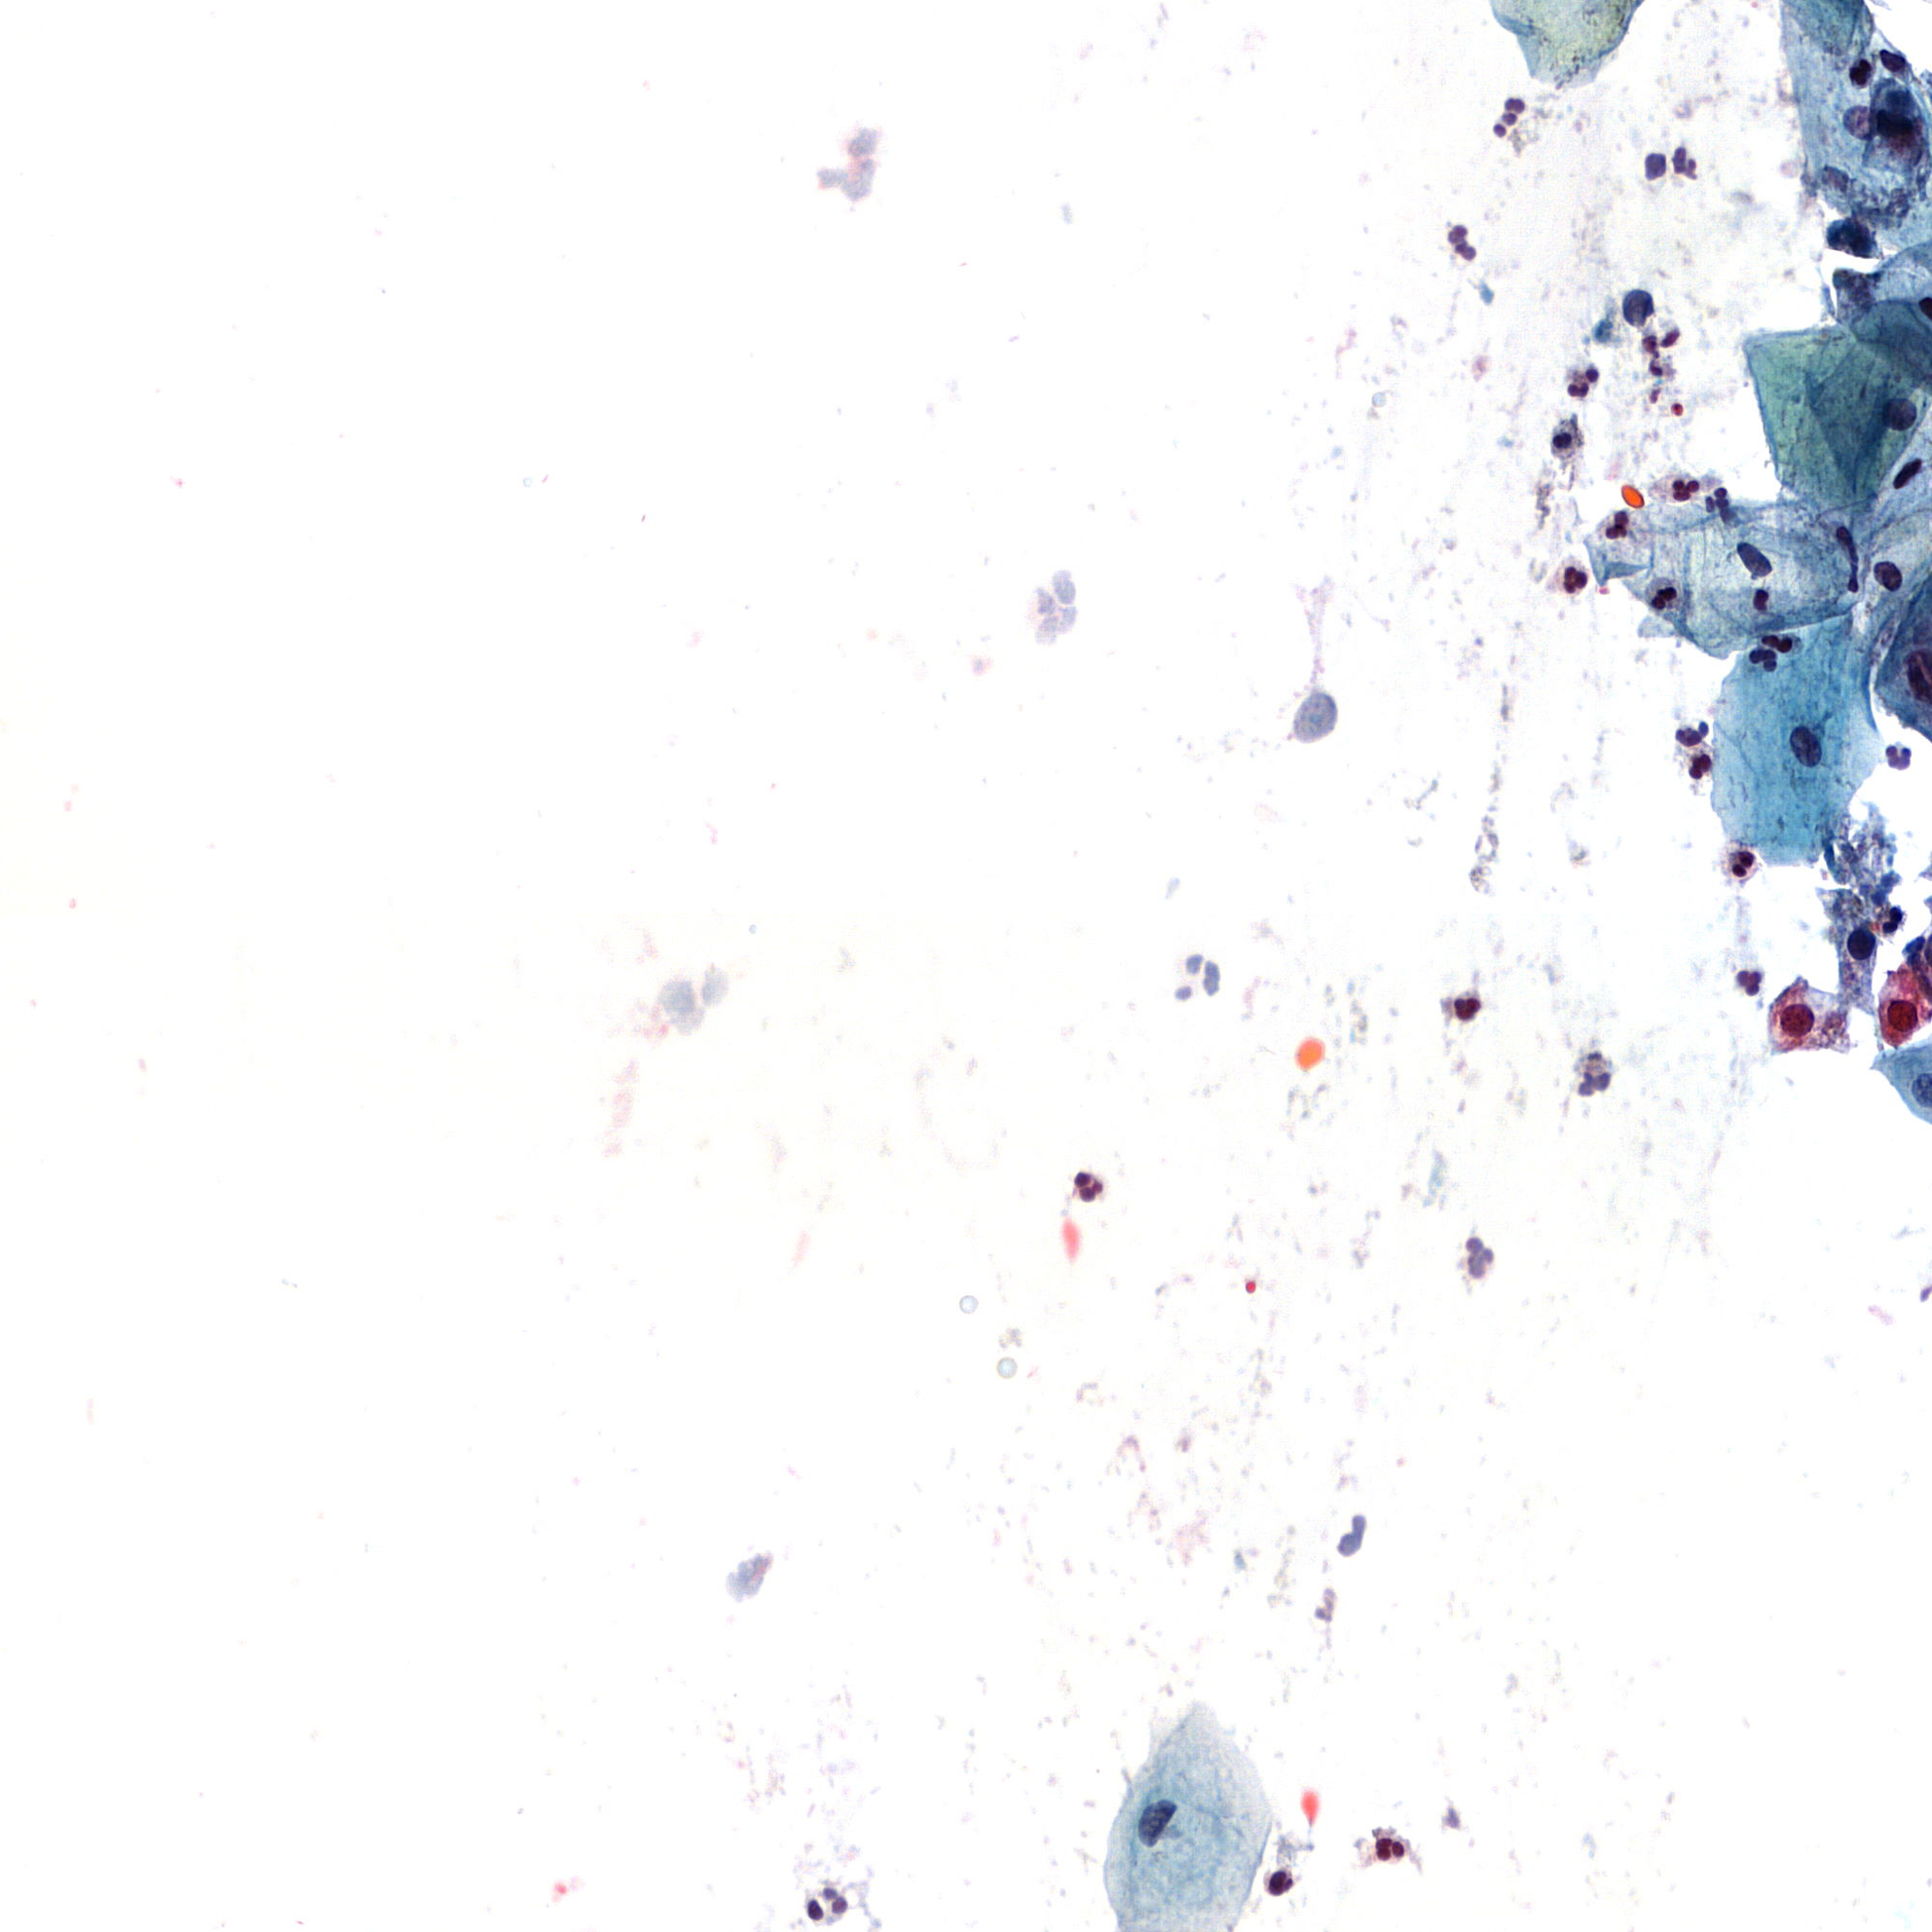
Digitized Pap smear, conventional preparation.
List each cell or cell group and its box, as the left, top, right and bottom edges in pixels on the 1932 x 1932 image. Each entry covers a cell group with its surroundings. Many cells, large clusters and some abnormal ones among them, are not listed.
- left=1795, top=931, right=1932, bottom=1203: abnormal epithelial cells
- left=1032, top=1646, right=1342, bottom=1931: abnormal epithelial cells